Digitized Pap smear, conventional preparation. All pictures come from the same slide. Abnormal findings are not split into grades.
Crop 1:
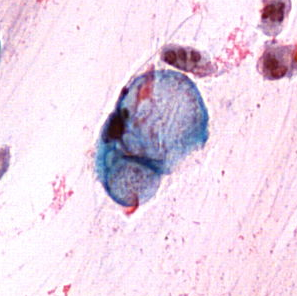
Classified as epithelial cell abnormality.
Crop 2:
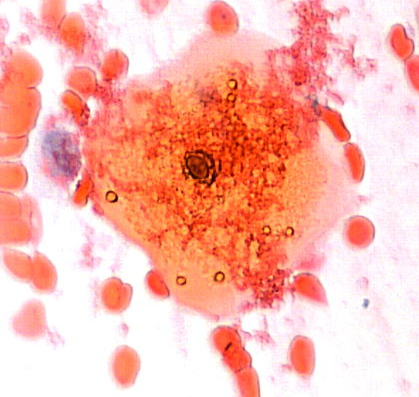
Classified as negative for intraepithelial lesion or malignancy (NILM).